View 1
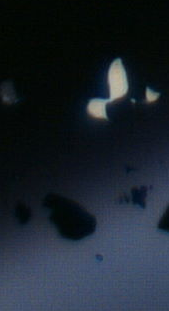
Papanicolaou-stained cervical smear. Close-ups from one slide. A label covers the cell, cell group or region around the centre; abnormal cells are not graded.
Screening result: not interpretable
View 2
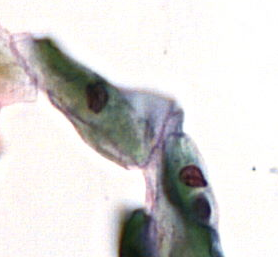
Screening result: normal cells (NILM)
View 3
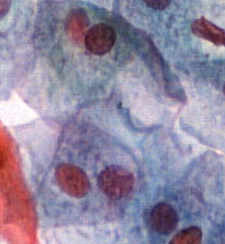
Screening result: normal cells (NILM)